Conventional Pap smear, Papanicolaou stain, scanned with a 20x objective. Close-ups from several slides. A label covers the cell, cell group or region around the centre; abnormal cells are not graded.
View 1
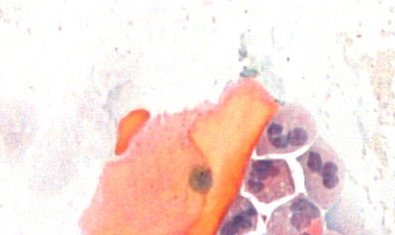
Screening result: no epithelial abnormality (NILM)
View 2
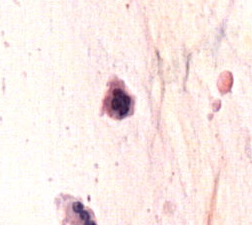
Screening result: not interpretable
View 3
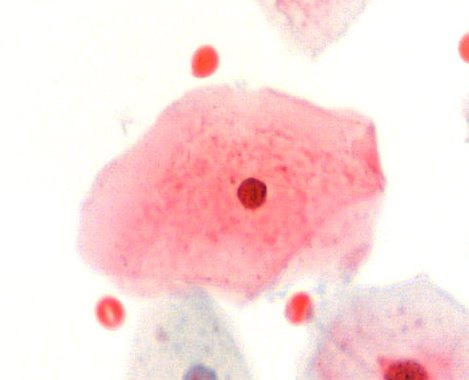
Screening result: no epithelial abnormality (NILM)
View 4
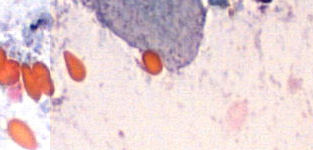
Screening result: not interpretable
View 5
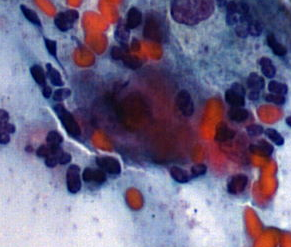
Screening result: not interpretable
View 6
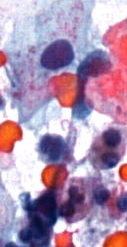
Screening result: abnormal cells (epithelial cell abnormality)
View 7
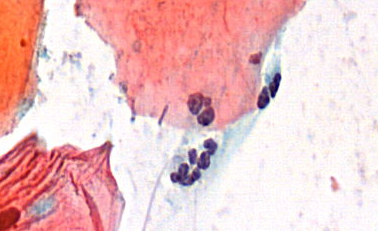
Screening result: not interpretable
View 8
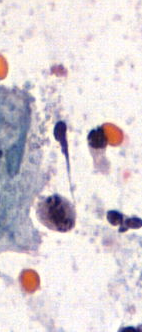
Screening result: not interpretable